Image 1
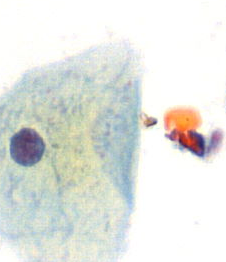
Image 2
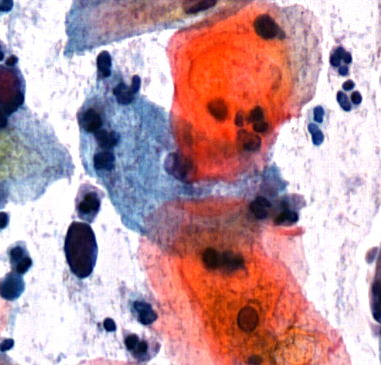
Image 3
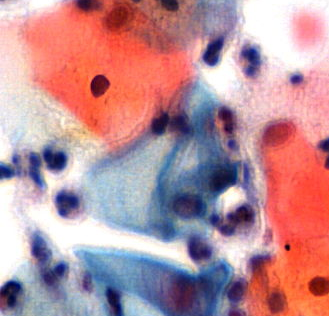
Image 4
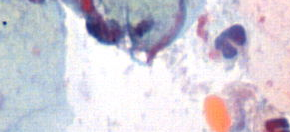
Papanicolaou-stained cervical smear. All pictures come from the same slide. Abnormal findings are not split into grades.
Image 1: negative for intraepithelial lesion or malignancy (NILM)
Image 2: not interpretable
Image 3: not interpretable
Image 4: not interpretable